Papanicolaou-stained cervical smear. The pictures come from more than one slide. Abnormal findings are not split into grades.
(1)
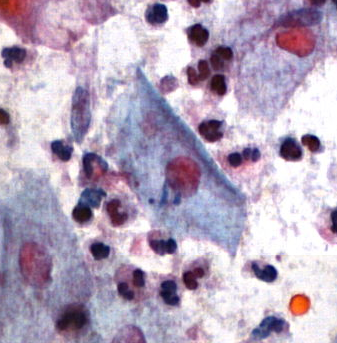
{"screening_result": "abnormal cells (epithelial cell abnormality)"}
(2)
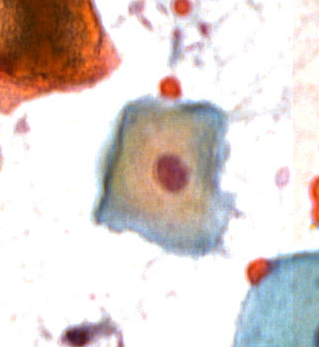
{"screening_result": "normal cells (NILM)"}
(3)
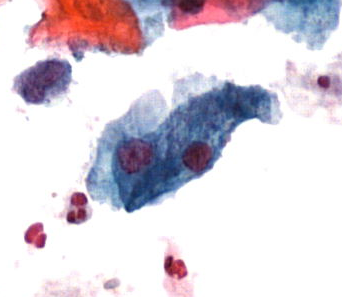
{"screening_result": "normal cells (NILM)"}
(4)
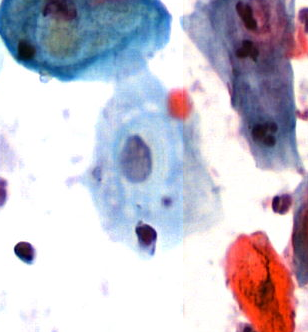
{"screening_result": "abnormal cells (epithelial cell abnormality)"}
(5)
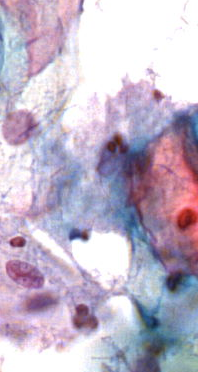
{"screening_result": "normal cells (NILM)"}